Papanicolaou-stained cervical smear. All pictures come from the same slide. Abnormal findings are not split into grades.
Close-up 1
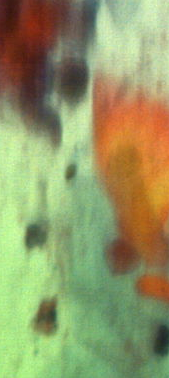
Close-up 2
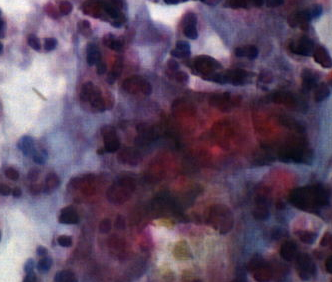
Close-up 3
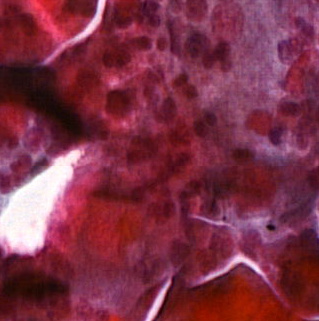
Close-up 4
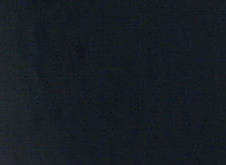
Close-up 1: not interpretable
Close-up 2: abnormal epithelial cells
Close-up 3: not interpretable
Close-up 4: not interpretable